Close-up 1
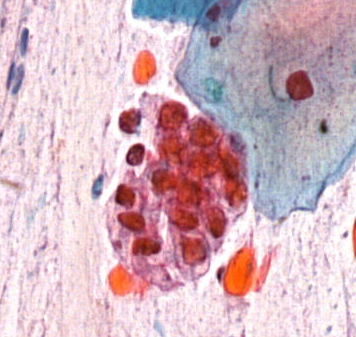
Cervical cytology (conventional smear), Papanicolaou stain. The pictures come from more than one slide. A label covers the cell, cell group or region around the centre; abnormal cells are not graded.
Screening result: negative for intraepithelial lesion or malignancy (NILM)
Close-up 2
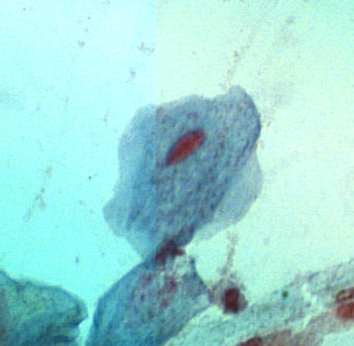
Screening result: negative for intraepithelial lesion or malignancy (NILM)
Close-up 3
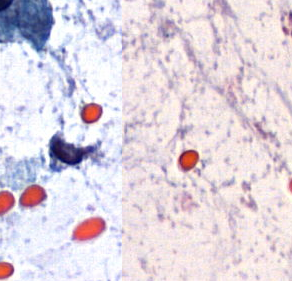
Screening result: not interpretable
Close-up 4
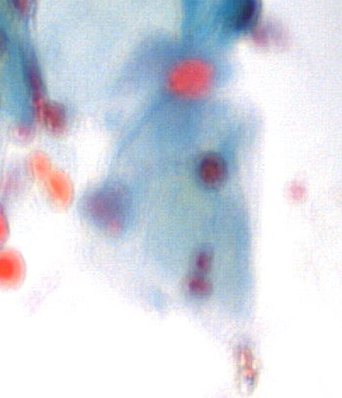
Screening result: not interpretable
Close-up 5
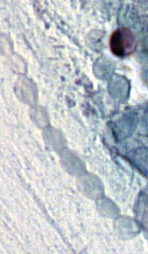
Screening result: not interpretable